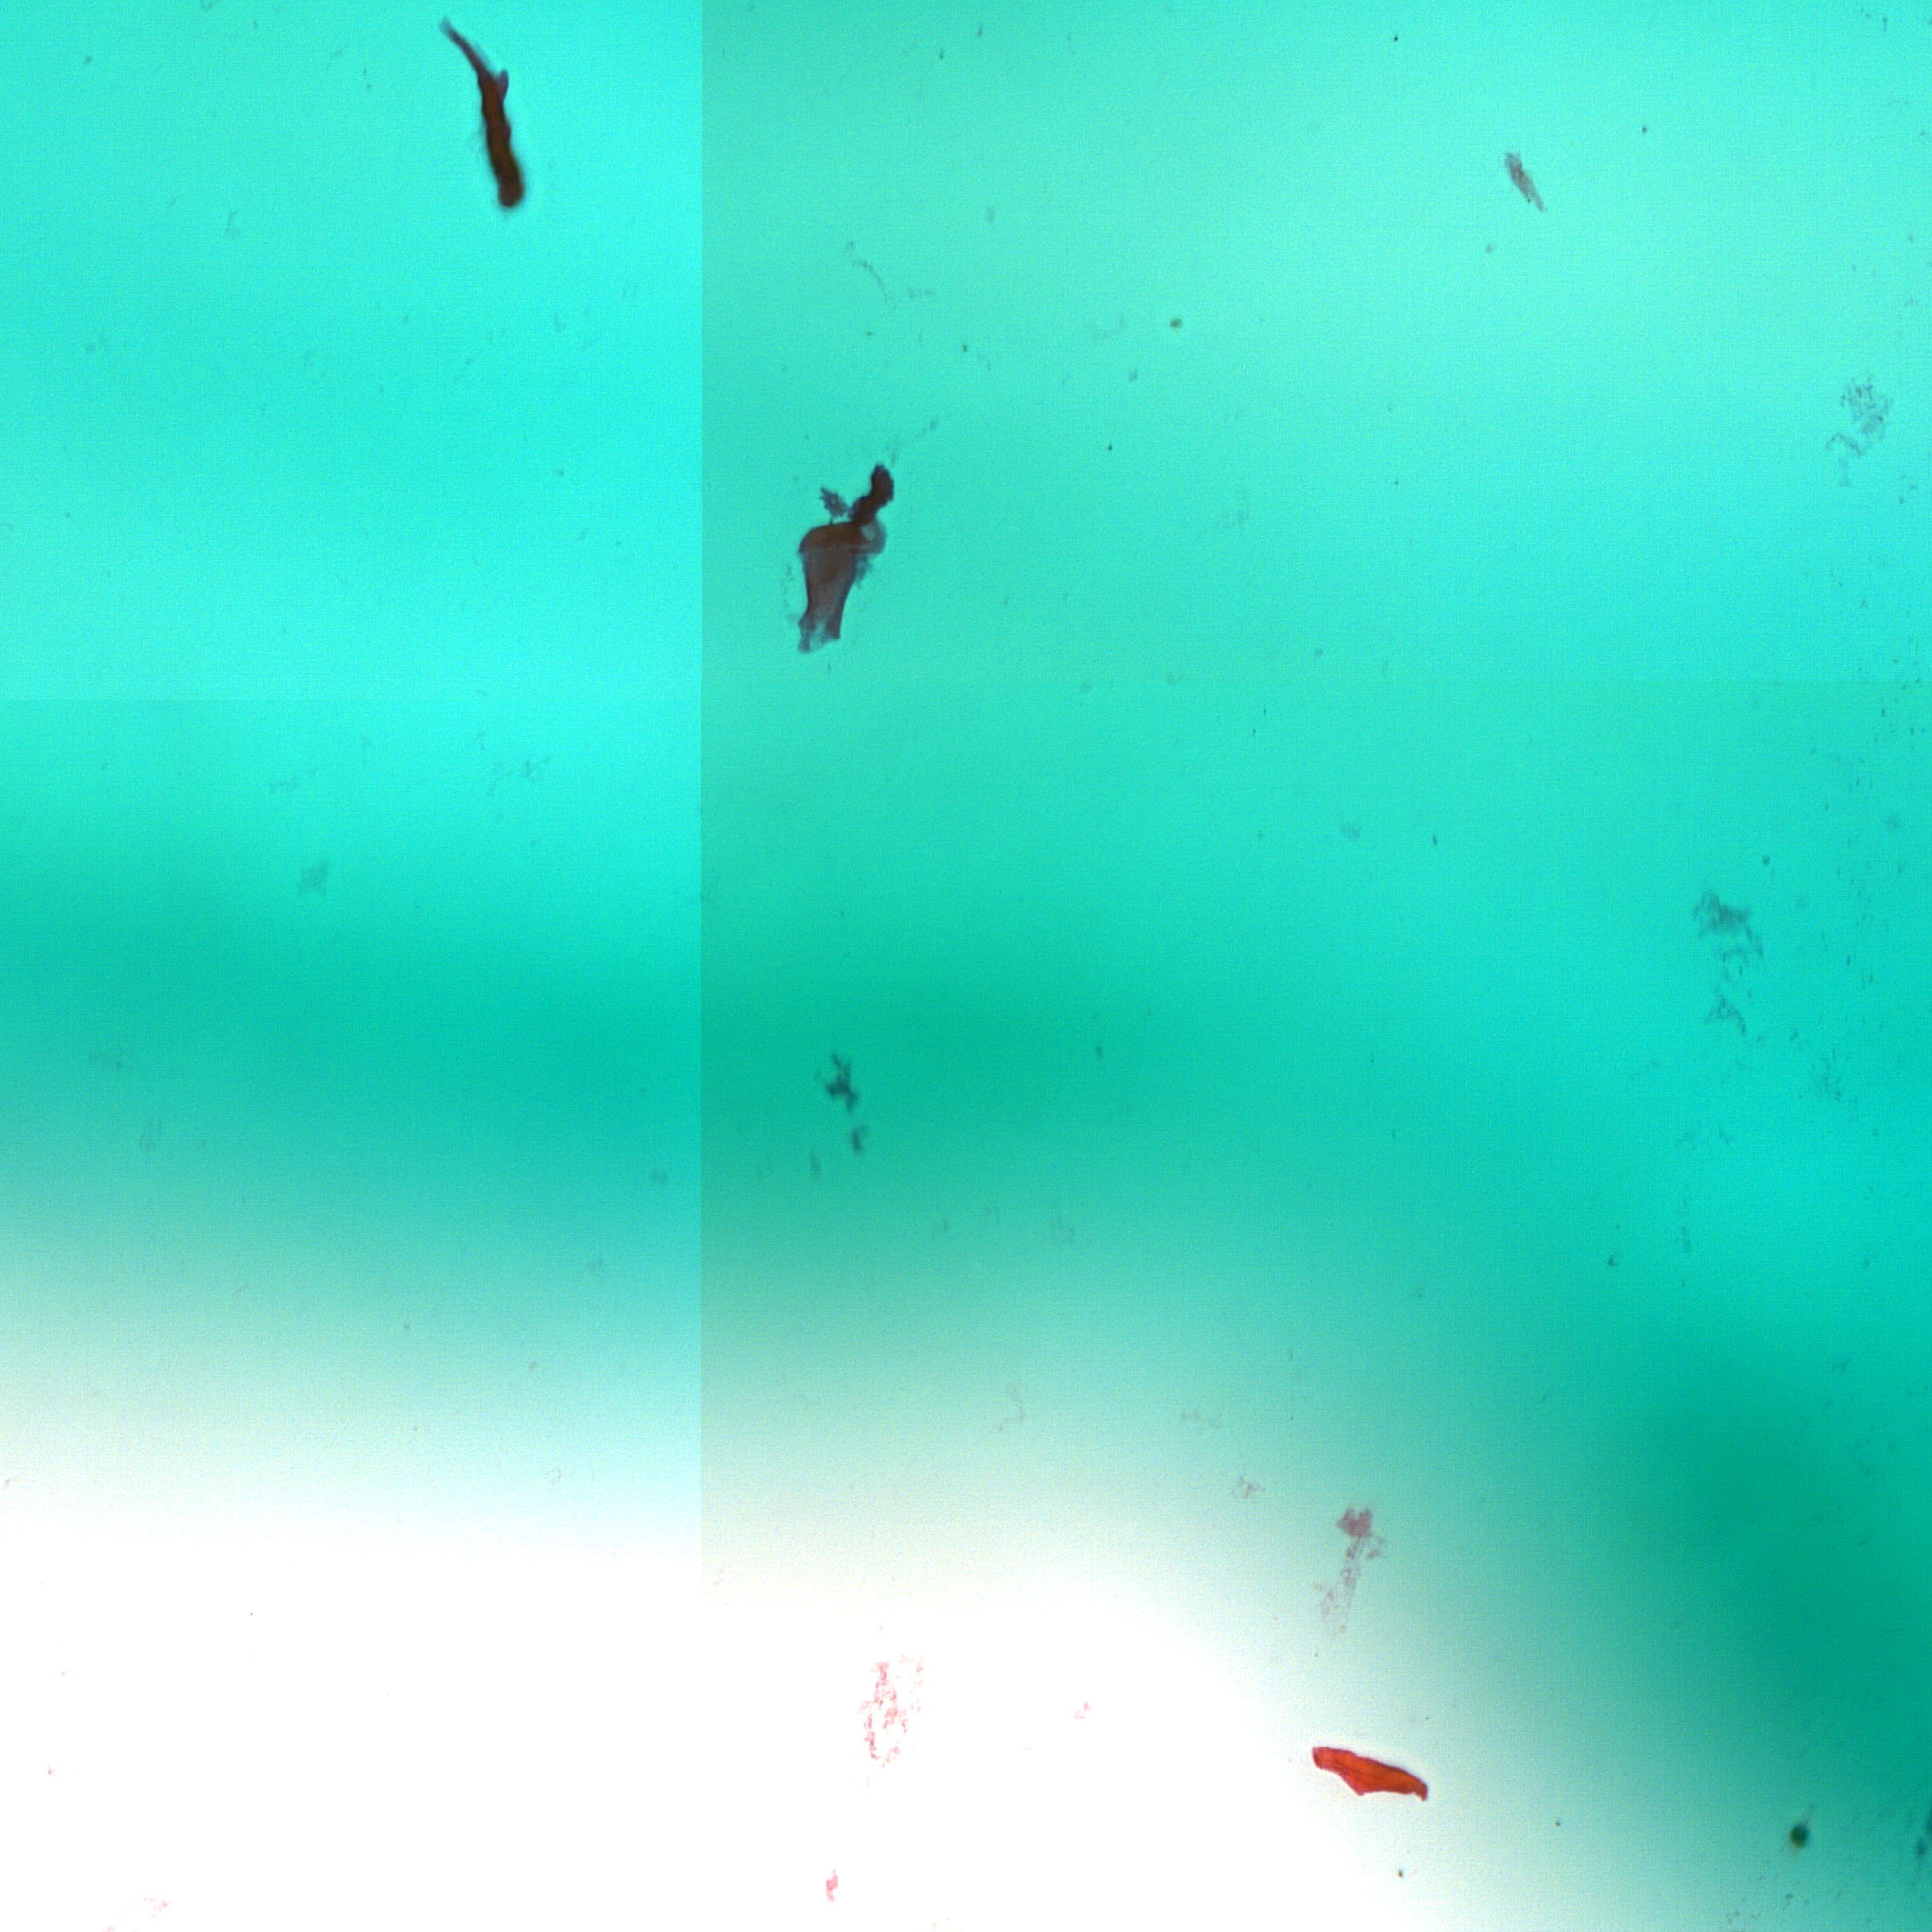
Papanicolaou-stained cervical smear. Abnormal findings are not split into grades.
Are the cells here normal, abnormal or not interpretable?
Seen here: not interpretable.